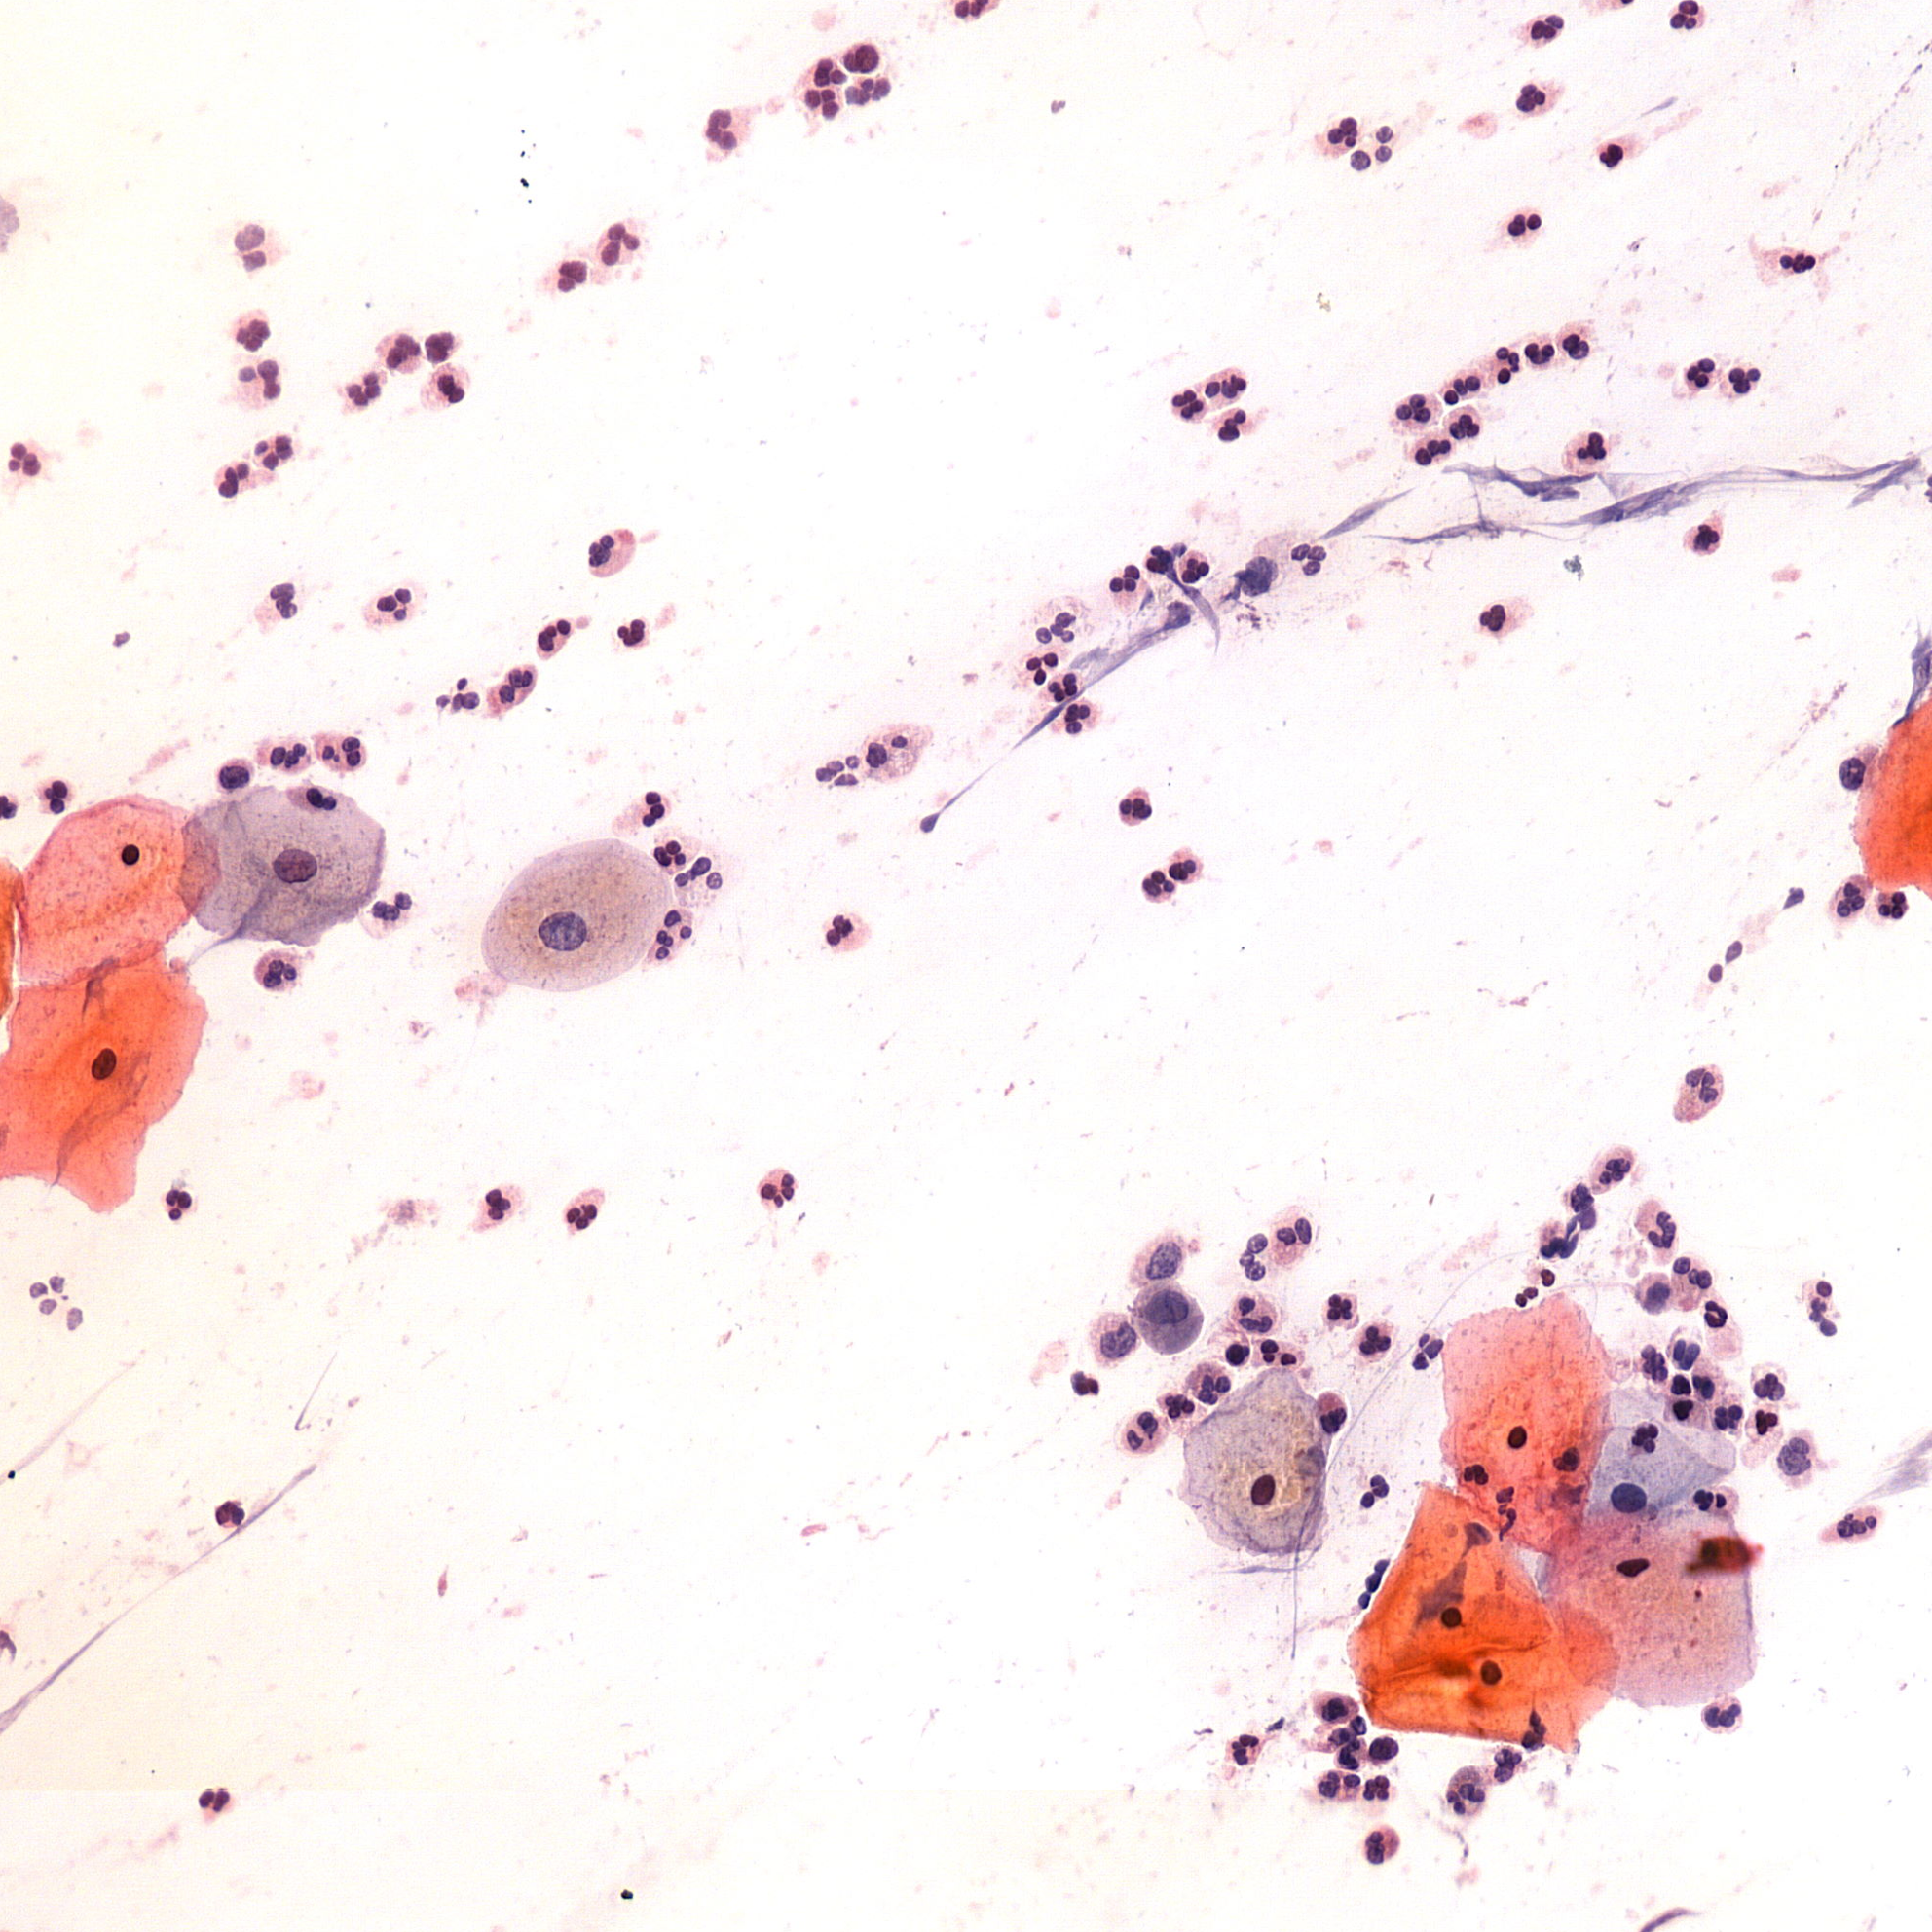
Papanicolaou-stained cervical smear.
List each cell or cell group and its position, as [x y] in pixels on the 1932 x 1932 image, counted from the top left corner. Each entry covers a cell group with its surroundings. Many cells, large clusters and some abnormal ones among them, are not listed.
Epithelial cell abnormality: [580 914]
Normal cells (NILM): [1652 1578]